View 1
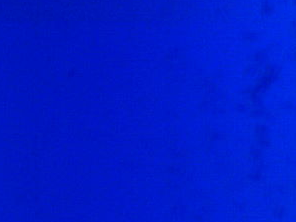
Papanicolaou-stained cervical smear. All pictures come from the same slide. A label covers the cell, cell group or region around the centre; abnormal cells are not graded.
Not suitable for evaluation.
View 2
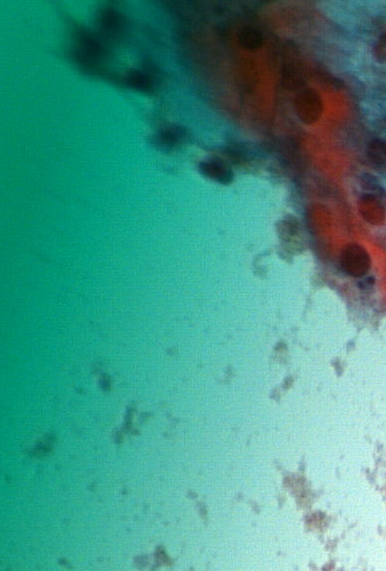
Interpretation: not suitable for evaluation.
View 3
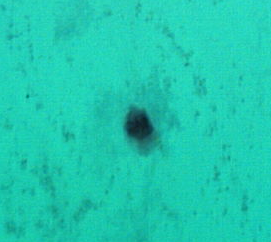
Not suitable for evaluation.
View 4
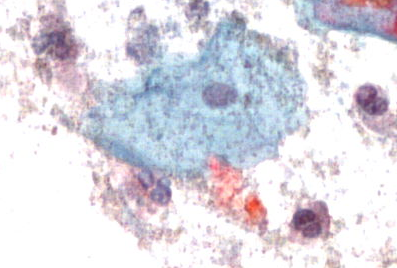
Classified as normal cells (NILM).
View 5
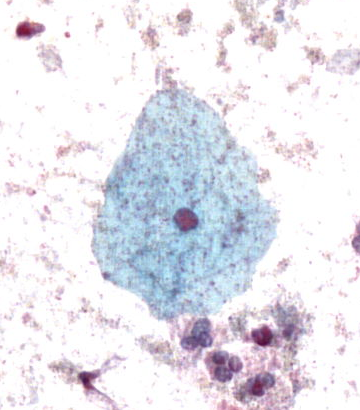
Interpretation: normal cells (NILM).